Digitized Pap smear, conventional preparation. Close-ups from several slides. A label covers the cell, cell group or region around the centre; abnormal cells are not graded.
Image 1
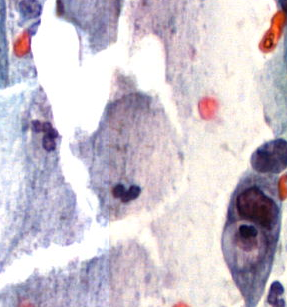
Abnormal cells (epithelial cell abnormality).
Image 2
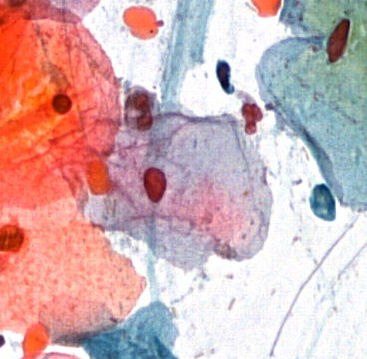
Interpretation: negative for intraepithelial lesion or malignancy (NILM).
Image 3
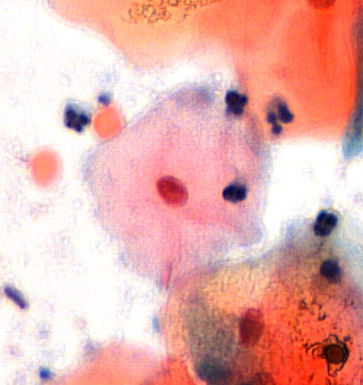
Seen here: negative for intraepithelial lesion or malignancy (NILM).
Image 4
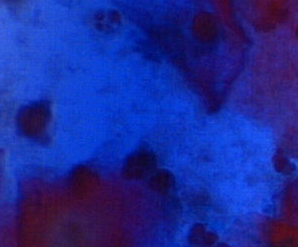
Not interpretable.
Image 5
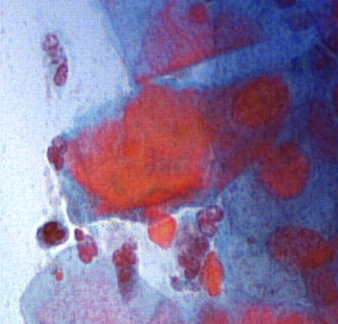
Not interpretable.
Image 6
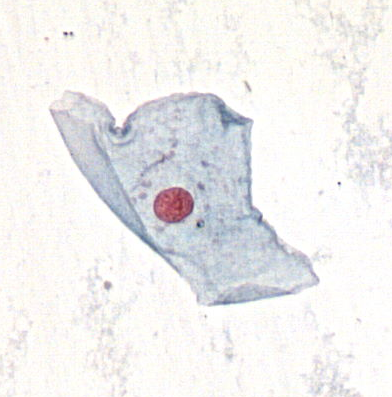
Classified as negative for intraepithelial lesion or malignancy (NILM).